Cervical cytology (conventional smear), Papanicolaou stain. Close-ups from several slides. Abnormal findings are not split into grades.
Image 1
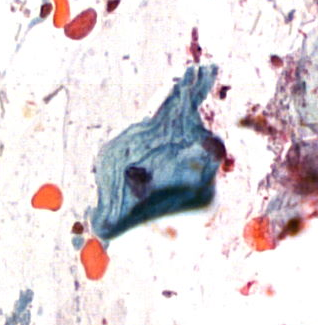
Screening result: normal cells (NILM)
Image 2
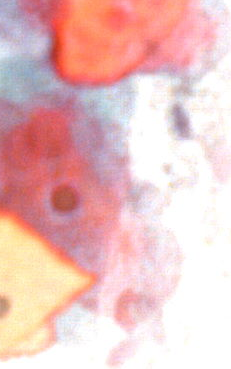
Screening result: normal cells (NILM)
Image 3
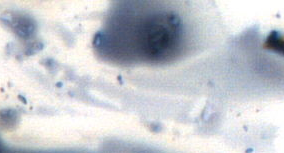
Screening result: not interpretable
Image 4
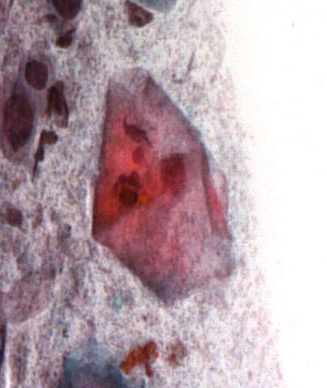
Screening result: normal cells (NILM)